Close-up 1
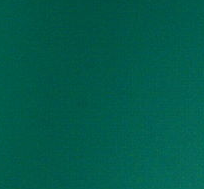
Cervical cytology (conventional smear), Papanicolaou stain.
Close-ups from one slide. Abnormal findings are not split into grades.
Classified as not suitable for evaluation.
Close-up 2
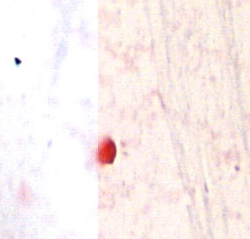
Read as not suitable for evaluation.
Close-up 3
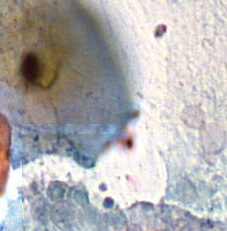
Classified as not suitable for evaluation.
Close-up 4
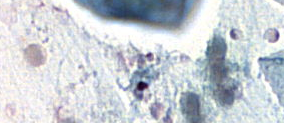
Seen here: not suitable for evaluation.
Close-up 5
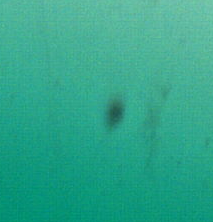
Not suitable for evaluation.